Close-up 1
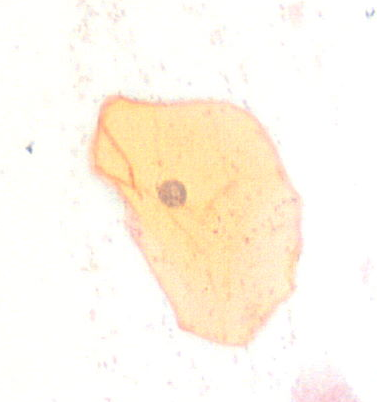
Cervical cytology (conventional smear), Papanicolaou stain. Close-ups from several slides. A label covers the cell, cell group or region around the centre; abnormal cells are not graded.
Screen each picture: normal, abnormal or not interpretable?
Classified as normal cells (NILM).
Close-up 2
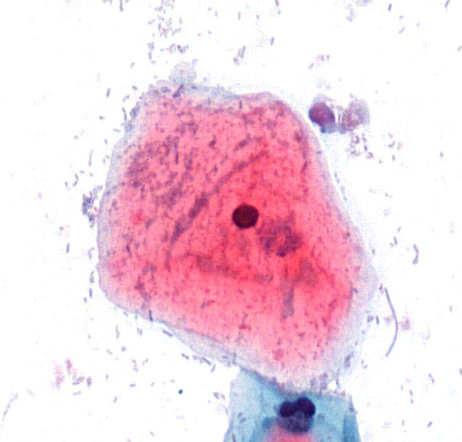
Read as normal cells (NILM).
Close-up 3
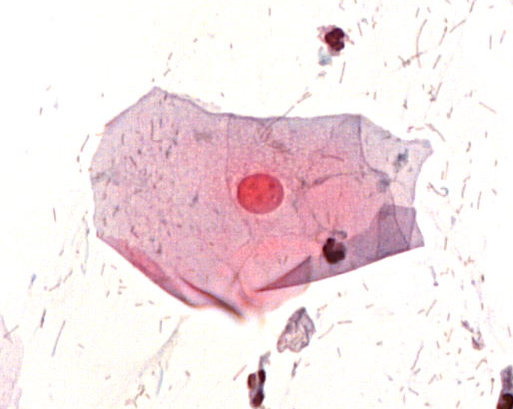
Normal cells (NILM).
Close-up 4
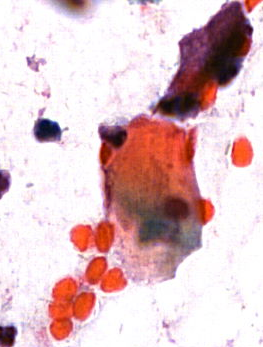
Classified as normal cells (NILM).
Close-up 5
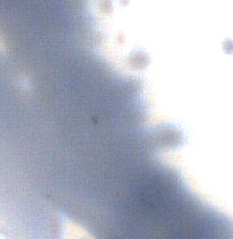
Classified as unsuitable for assessment.
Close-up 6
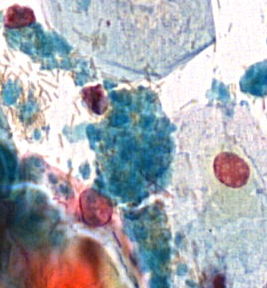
Classified as normal cells (NILM).
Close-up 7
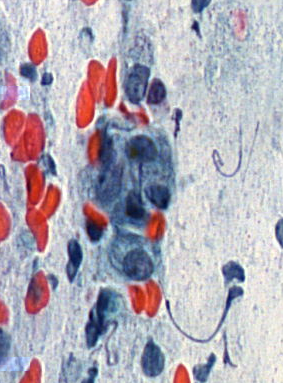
Seen here: normal cells (NILM).
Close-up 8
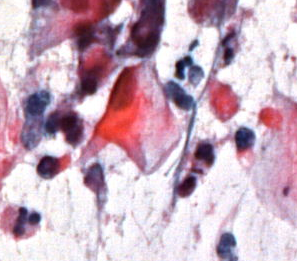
Read as unsuitable for assessment.